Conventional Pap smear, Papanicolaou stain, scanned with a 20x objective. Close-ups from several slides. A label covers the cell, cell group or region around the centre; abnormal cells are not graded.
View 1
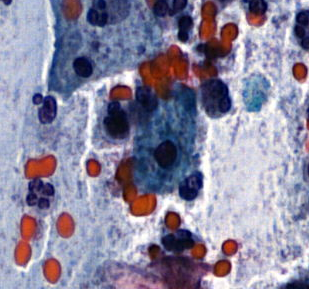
{"screening_result": "normal cells (NILM)"}
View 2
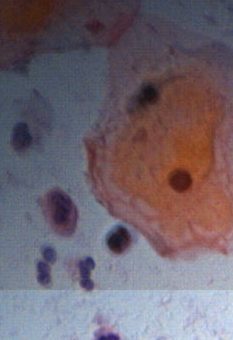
{"screening_result": "normal cells (NILM)"}
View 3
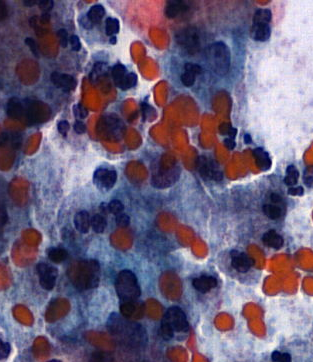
{"screening_result": "not interpretable"}